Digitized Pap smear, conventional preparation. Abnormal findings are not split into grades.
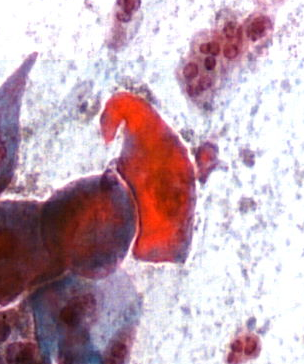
Screening result: abnormal epithelial cells